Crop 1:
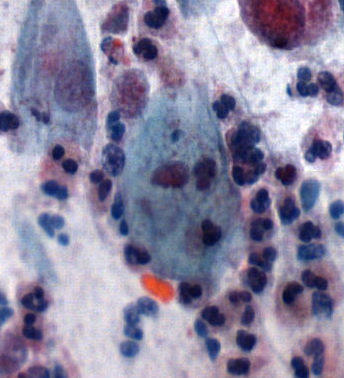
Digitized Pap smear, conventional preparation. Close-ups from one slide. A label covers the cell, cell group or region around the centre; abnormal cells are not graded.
Screening result: no epithelial abnormality (NILM)
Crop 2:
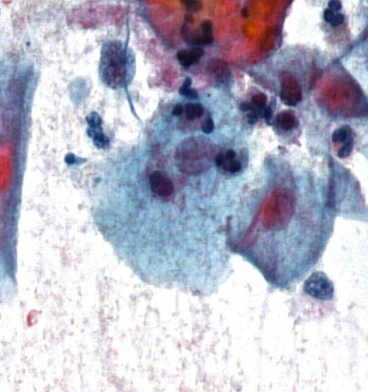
Screening result: not suitable for evaluation
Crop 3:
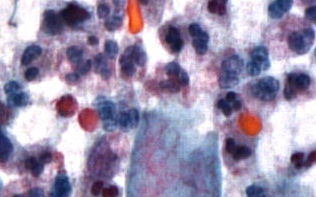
Screening result: not suitable for evaluation
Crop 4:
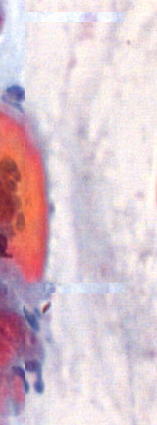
Screening result: not suitable for evaluation
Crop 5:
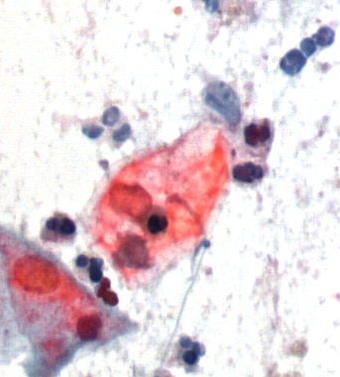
Screening result: abnormal epithelial cells
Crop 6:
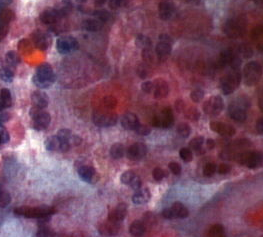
Screening result: not suitable for evaluation